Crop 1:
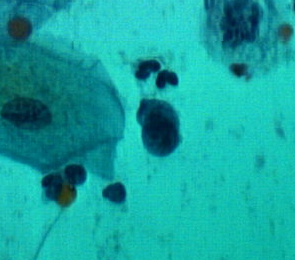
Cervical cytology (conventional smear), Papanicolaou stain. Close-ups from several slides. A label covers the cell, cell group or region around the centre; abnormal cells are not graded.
Epithelial cell abnormality.
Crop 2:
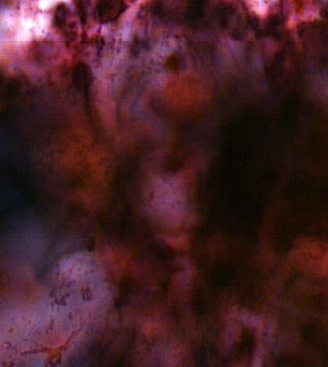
Classified as not suitable for evaluation.
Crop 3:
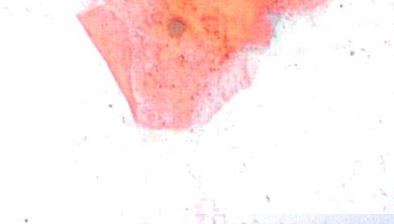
Seen here: not suitable for evaluation.